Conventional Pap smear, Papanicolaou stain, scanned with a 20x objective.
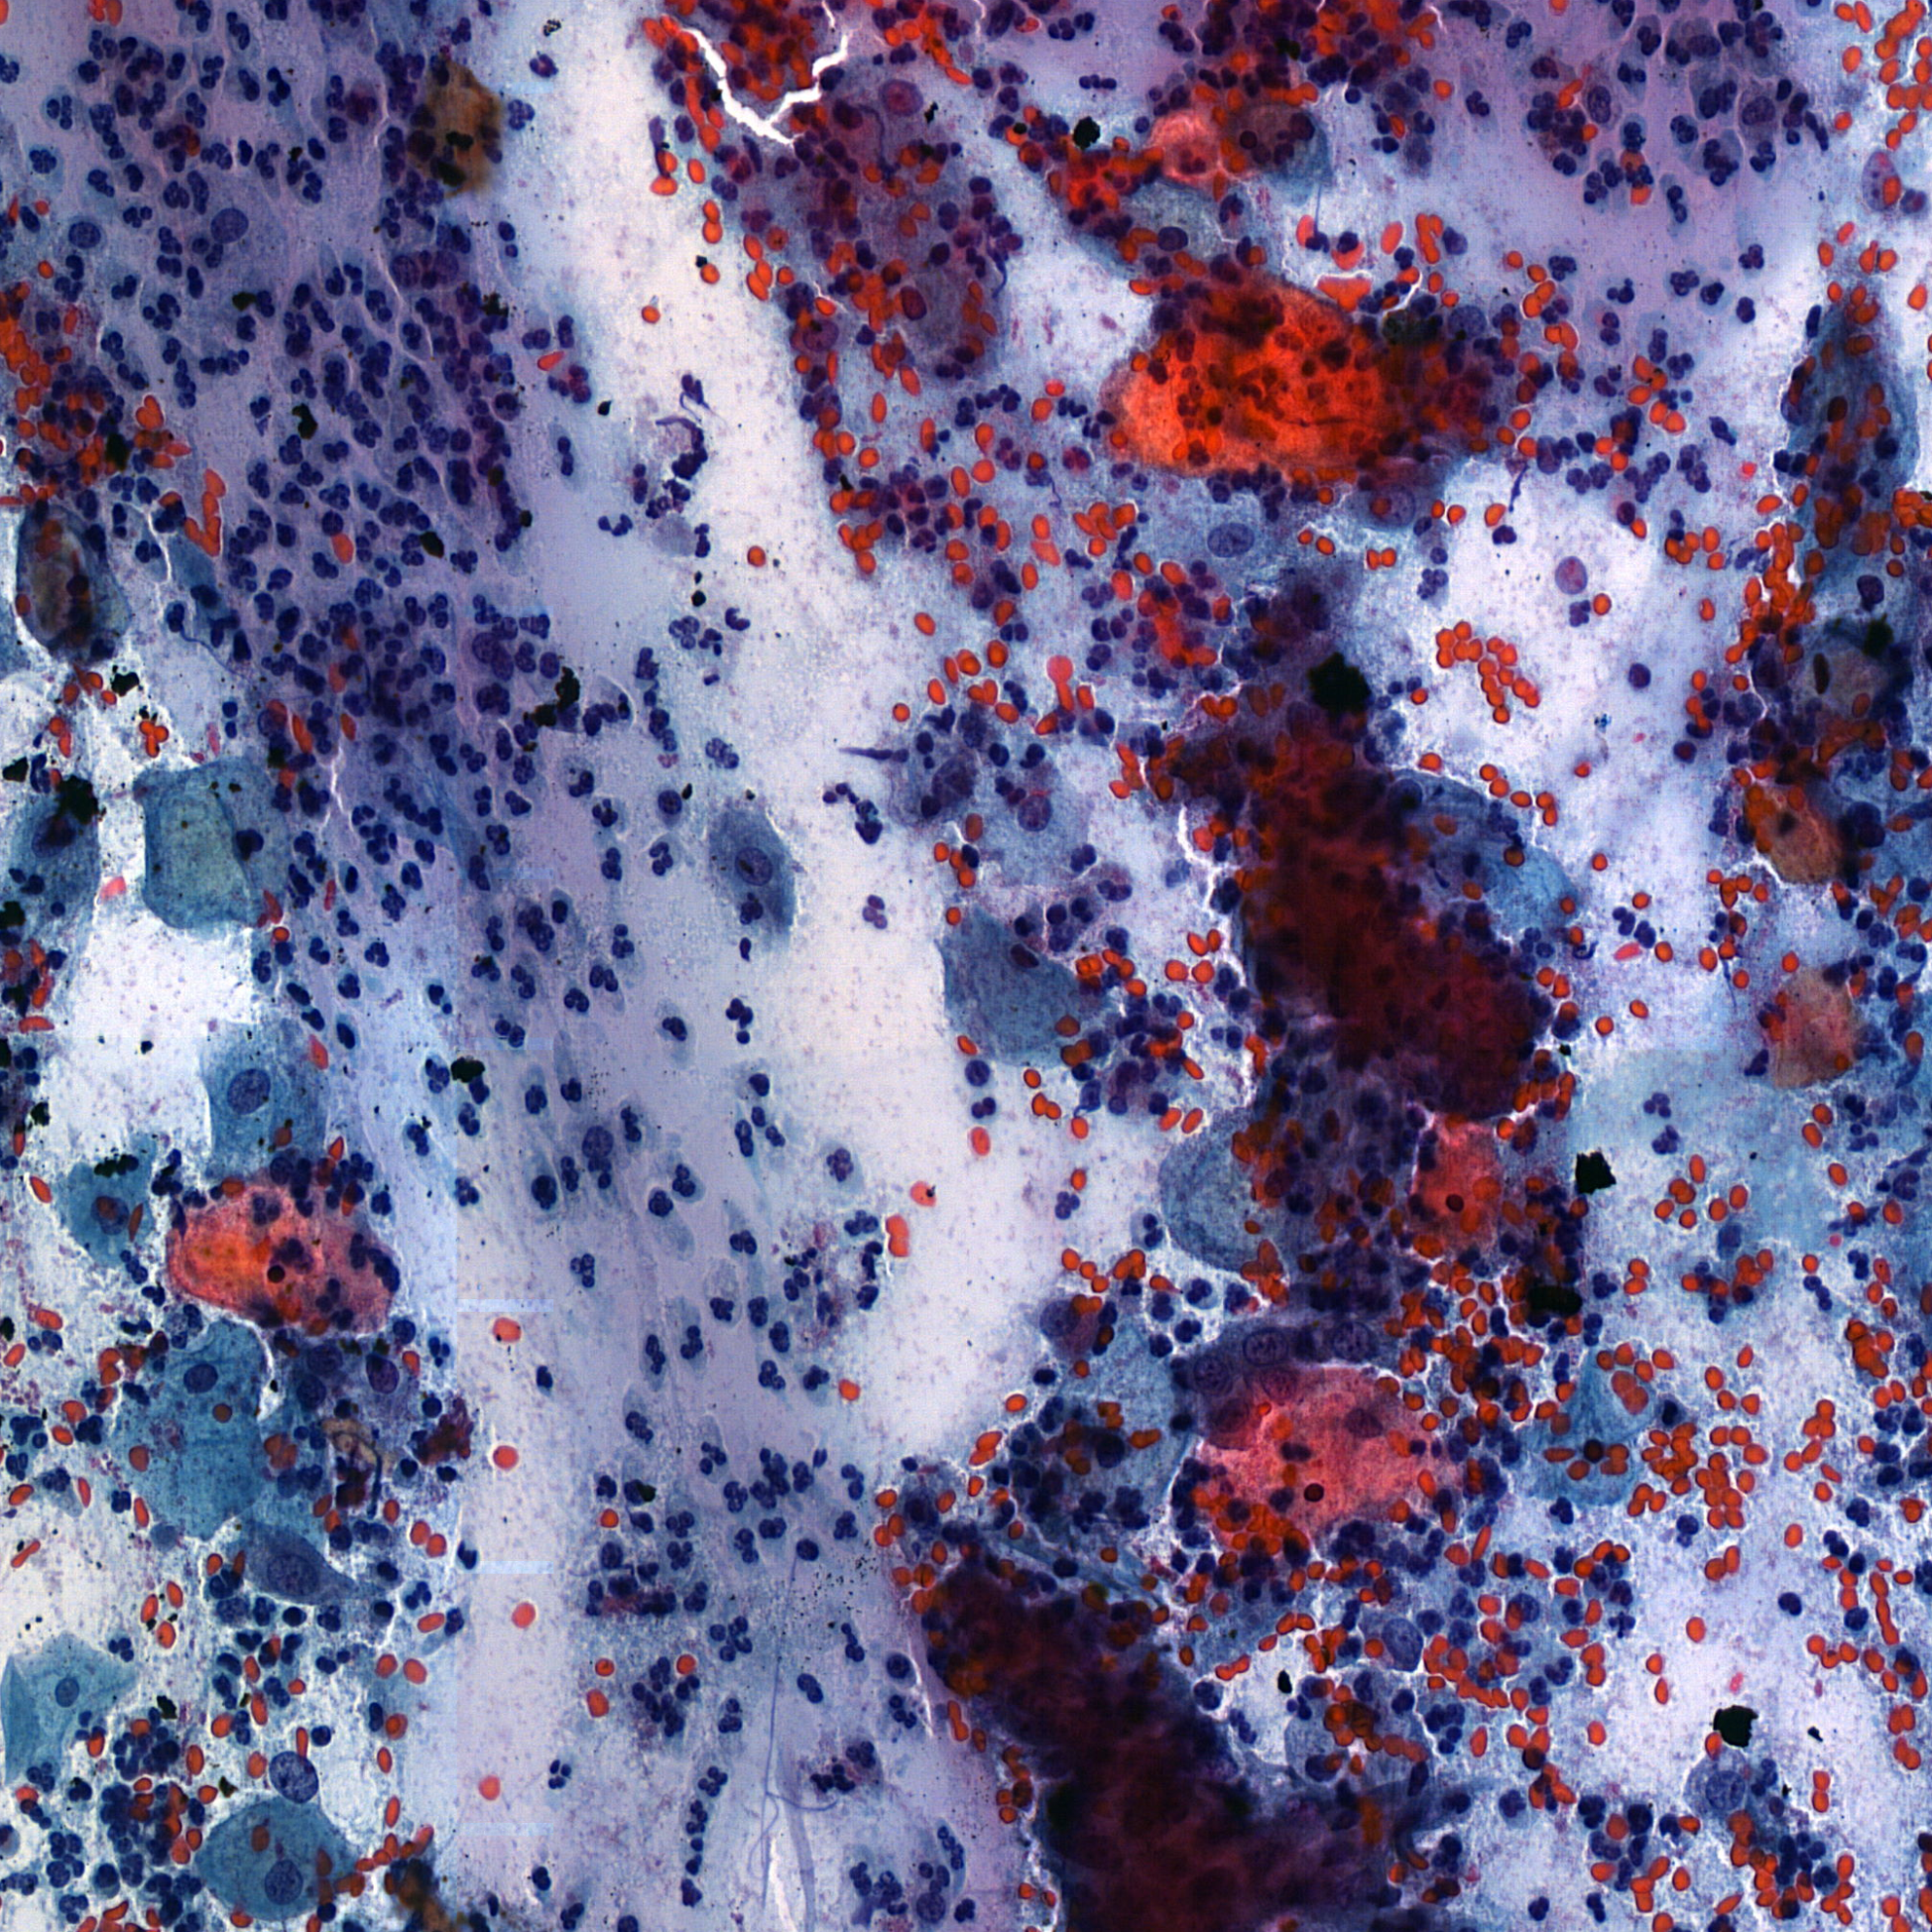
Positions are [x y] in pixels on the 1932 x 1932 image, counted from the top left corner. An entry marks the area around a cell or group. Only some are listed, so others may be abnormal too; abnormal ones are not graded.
Not interpretable at [22 358]
Normal cells (NILM) at [1296 397]
Normal cells (NILM) at [215 845]
Normal cells (NILM) at [44 882]
Not interpretable at [1553 918]
Normal cells (NILM) at [1018 985]
Normal cells (NILM) at [279 1104]
Normal cells (NILM) at [1204 1188]
Normal cells (NILM) at [81 1208]
Normal cells (NILM) at [1301 1430]
Normal cells (NILM) at [60 1718]